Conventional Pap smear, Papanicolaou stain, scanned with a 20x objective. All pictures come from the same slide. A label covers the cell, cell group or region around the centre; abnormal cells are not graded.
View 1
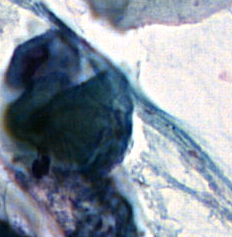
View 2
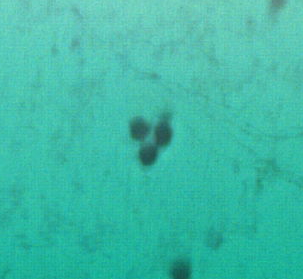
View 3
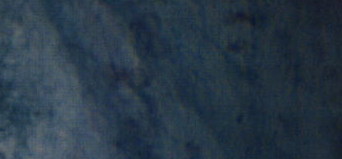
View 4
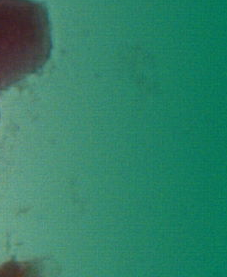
View 1: not suitable for evaluation
View 2: not suitable for evaluation
View 3: not suitable for evaluation
View 4: not suitable for evaluation